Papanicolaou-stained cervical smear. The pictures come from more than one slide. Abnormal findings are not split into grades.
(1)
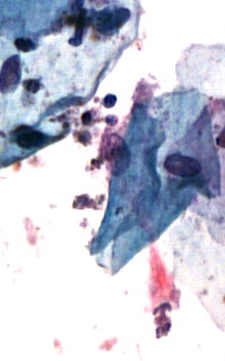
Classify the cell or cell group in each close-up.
Interpretation: negative for intraepithelial lesion or malignancy (NILM).
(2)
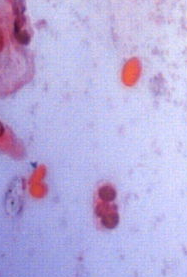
Read as not interpretable.